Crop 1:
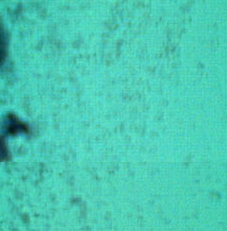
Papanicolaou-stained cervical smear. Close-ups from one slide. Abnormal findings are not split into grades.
{"screening_result": "not interpretable"}
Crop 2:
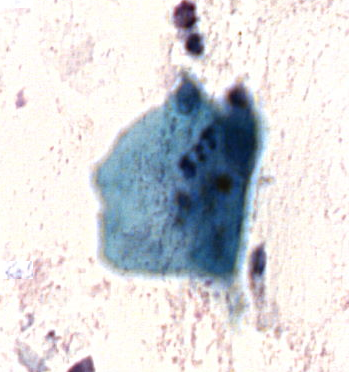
{"screening_result": "not interpretable"}
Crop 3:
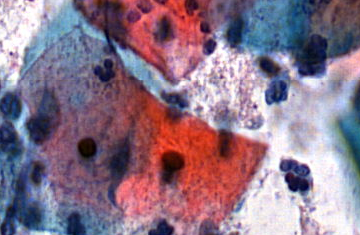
{"screening_result": "normal cells (NILM)"}
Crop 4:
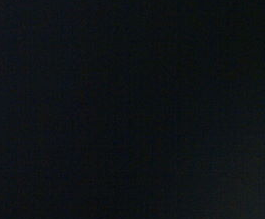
{"screening_result": "not interpretable"}
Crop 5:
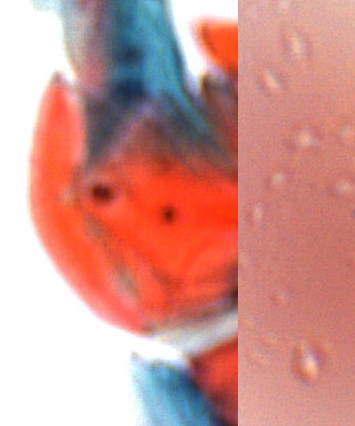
{"screening_result": "not interpretable"}